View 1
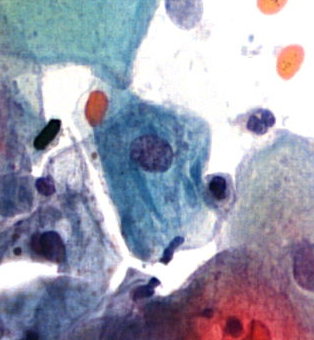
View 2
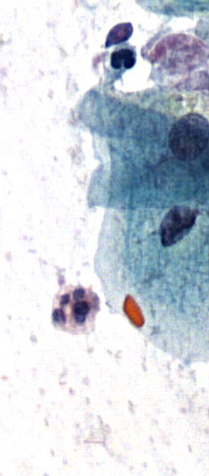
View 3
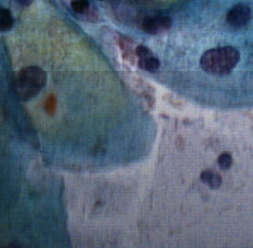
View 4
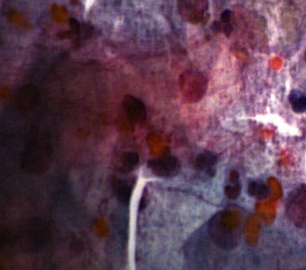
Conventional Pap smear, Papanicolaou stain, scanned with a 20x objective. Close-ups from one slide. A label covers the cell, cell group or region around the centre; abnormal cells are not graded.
View 1: no epithelial abnormality (NILM)
View 2: no epithelial abnormality (NILM)
View 3: no epithelial abnormality (NILM)
View 4: no epithelial abnormality (NILM)